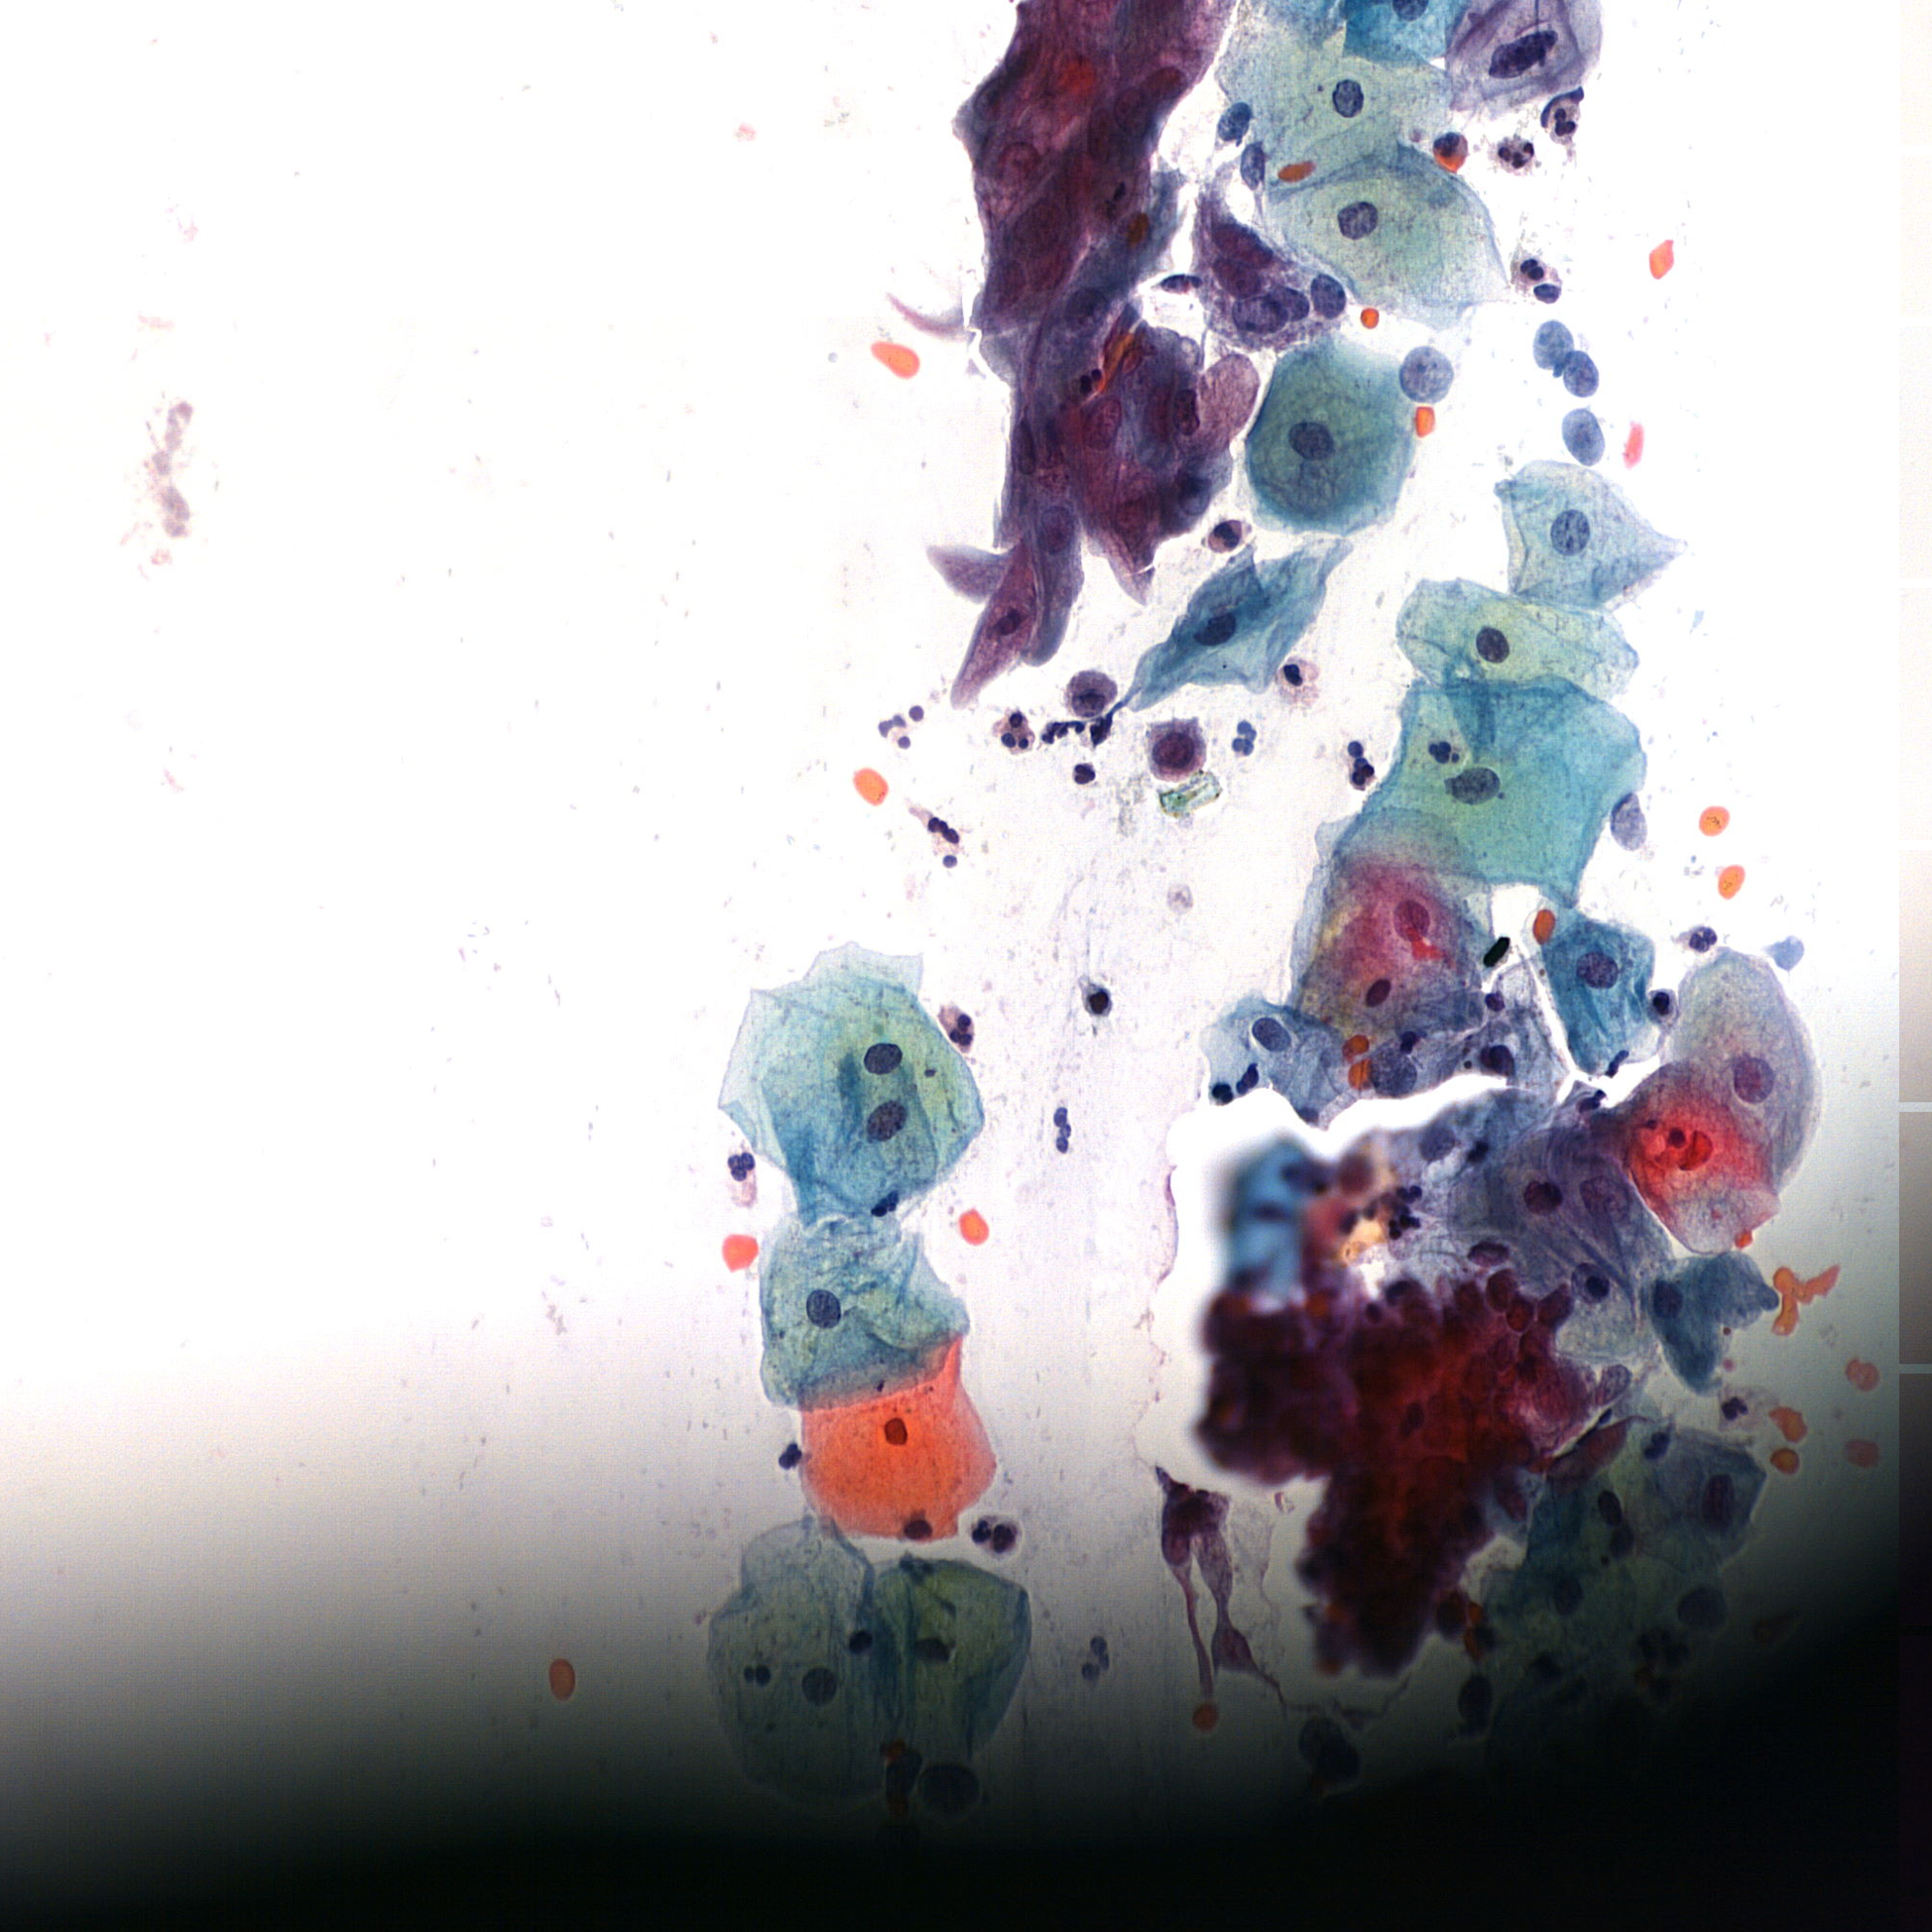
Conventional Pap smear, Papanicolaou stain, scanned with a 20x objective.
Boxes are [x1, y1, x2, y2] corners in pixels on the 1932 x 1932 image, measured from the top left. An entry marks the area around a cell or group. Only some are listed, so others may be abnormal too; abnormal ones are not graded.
- [1064, 476, 1402, 769]: epithelial cell abnormality
- [1451, 822, 1755, 1151]: normal, NILM